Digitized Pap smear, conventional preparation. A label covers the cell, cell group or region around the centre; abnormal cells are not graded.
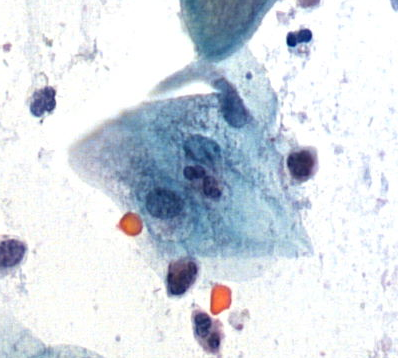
{"screening_result": "normal cells (NILM)"}